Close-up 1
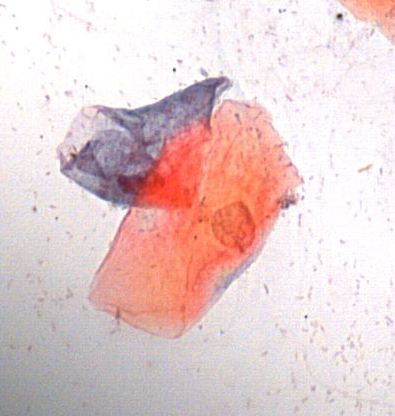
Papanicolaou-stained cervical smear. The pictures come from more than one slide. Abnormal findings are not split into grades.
Interpretation: epithelial cell abnormality.
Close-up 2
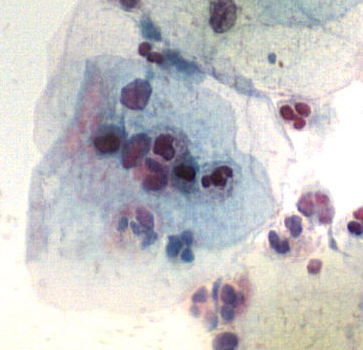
Classified as negative for intraepithelial lesion or malignancy (NILM).
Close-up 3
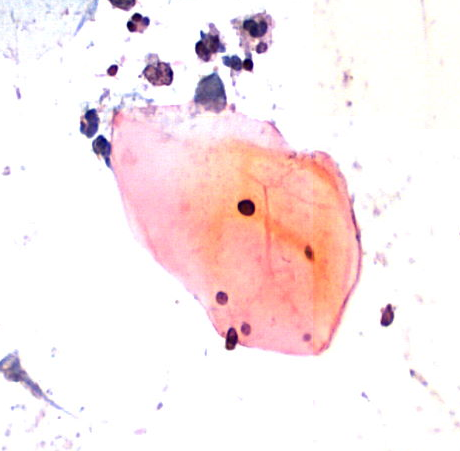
Interpretation: negative for intraepithelial lesion or malignancy (NILM).